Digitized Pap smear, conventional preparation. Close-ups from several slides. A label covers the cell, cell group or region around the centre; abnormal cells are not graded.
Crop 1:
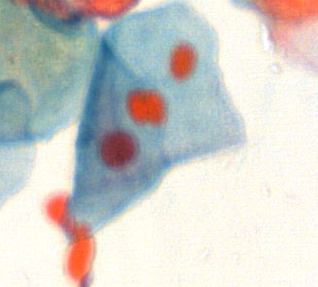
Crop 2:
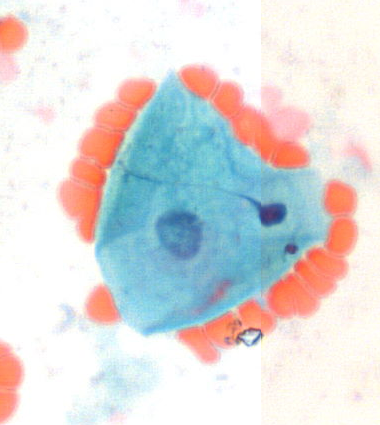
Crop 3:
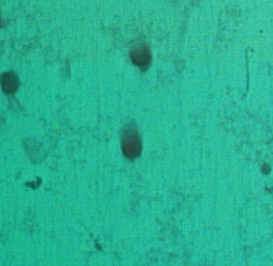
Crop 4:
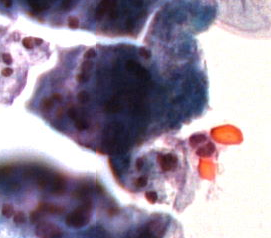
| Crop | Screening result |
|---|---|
| 1 | negative for intraepithelial lesion or malignancy (NILM) |
| 2 | negative for intraepithelial lesion or malignancy (NILM) |
| 3 | not interpretable |
| 4 | not interpretable |